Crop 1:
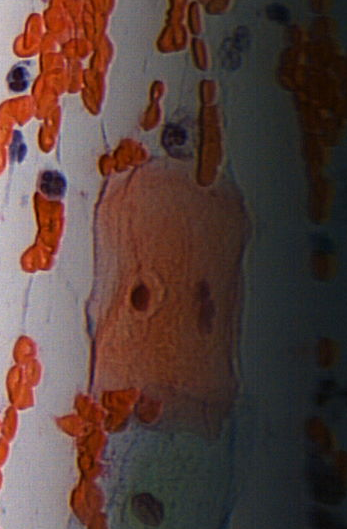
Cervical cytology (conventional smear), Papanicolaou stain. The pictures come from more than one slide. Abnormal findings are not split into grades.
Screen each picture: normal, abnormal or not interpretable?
Read as normal, NILM.
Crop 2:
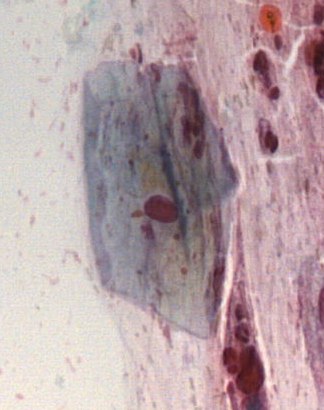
Normal, NILM.
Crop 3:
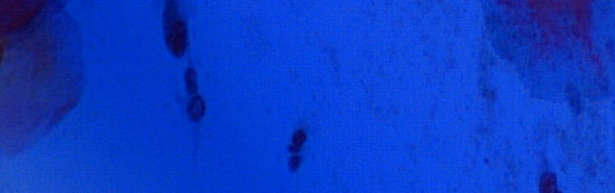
Read as not suitable for evaluation.
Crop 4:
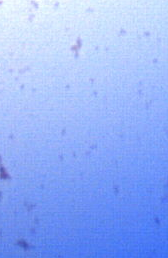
Classified as not suitable for evaluation.
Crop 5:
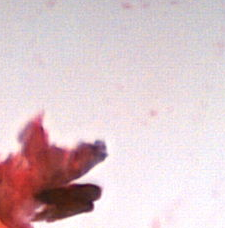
Seen here: not suitable for evaluation.
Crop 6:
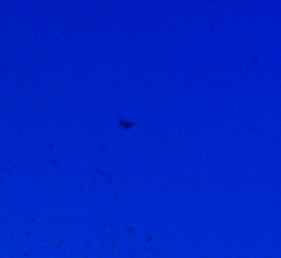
Interpretation: not suitable for evaluation.
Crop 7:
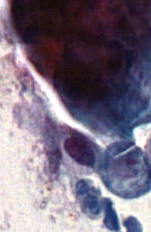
Seen here: not suitable for evaluation.
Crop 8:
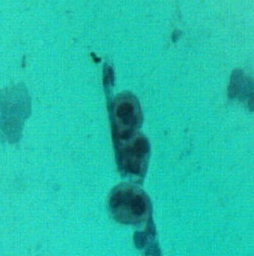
Seen here: not suitable for evaluation.